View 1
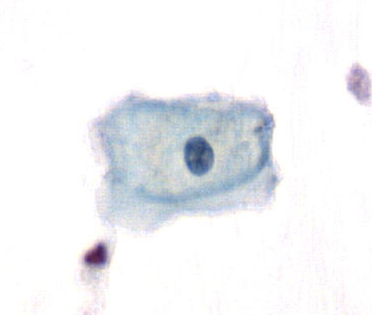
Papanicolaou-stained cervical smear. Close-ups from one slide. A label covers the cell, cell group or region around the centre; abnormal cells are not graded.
Read as no epithelial abnormality (NILM).
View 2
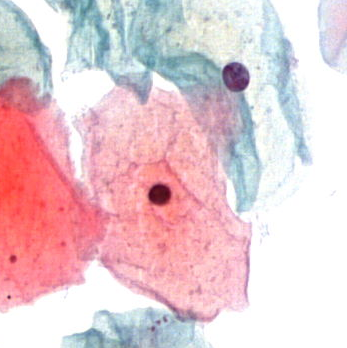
Read as no epithelial abnormality (NILM).
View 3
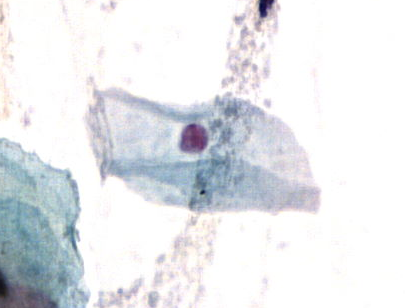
Read as no epithelial abnormality (NILM).
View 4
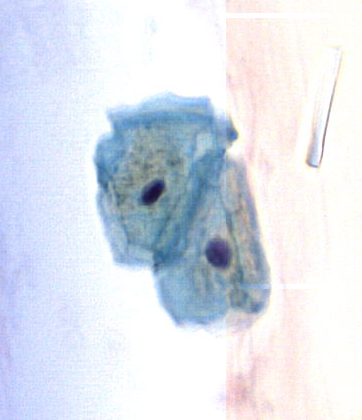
Interpretation: no epithelial abnormality (NILM).
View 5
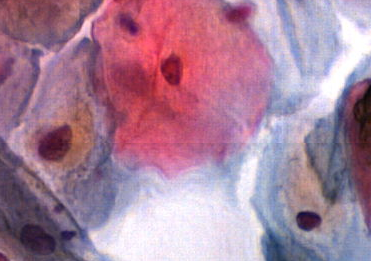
No epithelial abnormality (NILM).
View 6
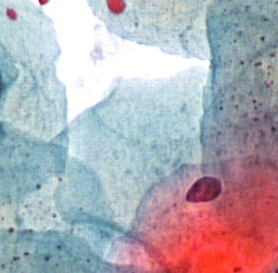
Interpretation: no epithelial abnormality (NILM).